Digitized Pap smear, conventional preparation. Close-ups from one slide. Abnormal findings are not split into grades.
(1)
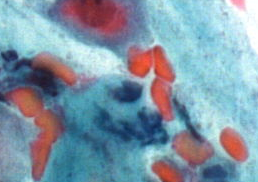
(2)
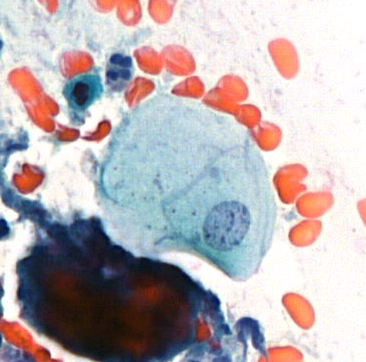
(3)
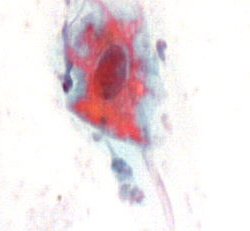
Image 1: not suitable for evaluation
Image 2: normal, NILM
Image 3: epithelial cell abnormality